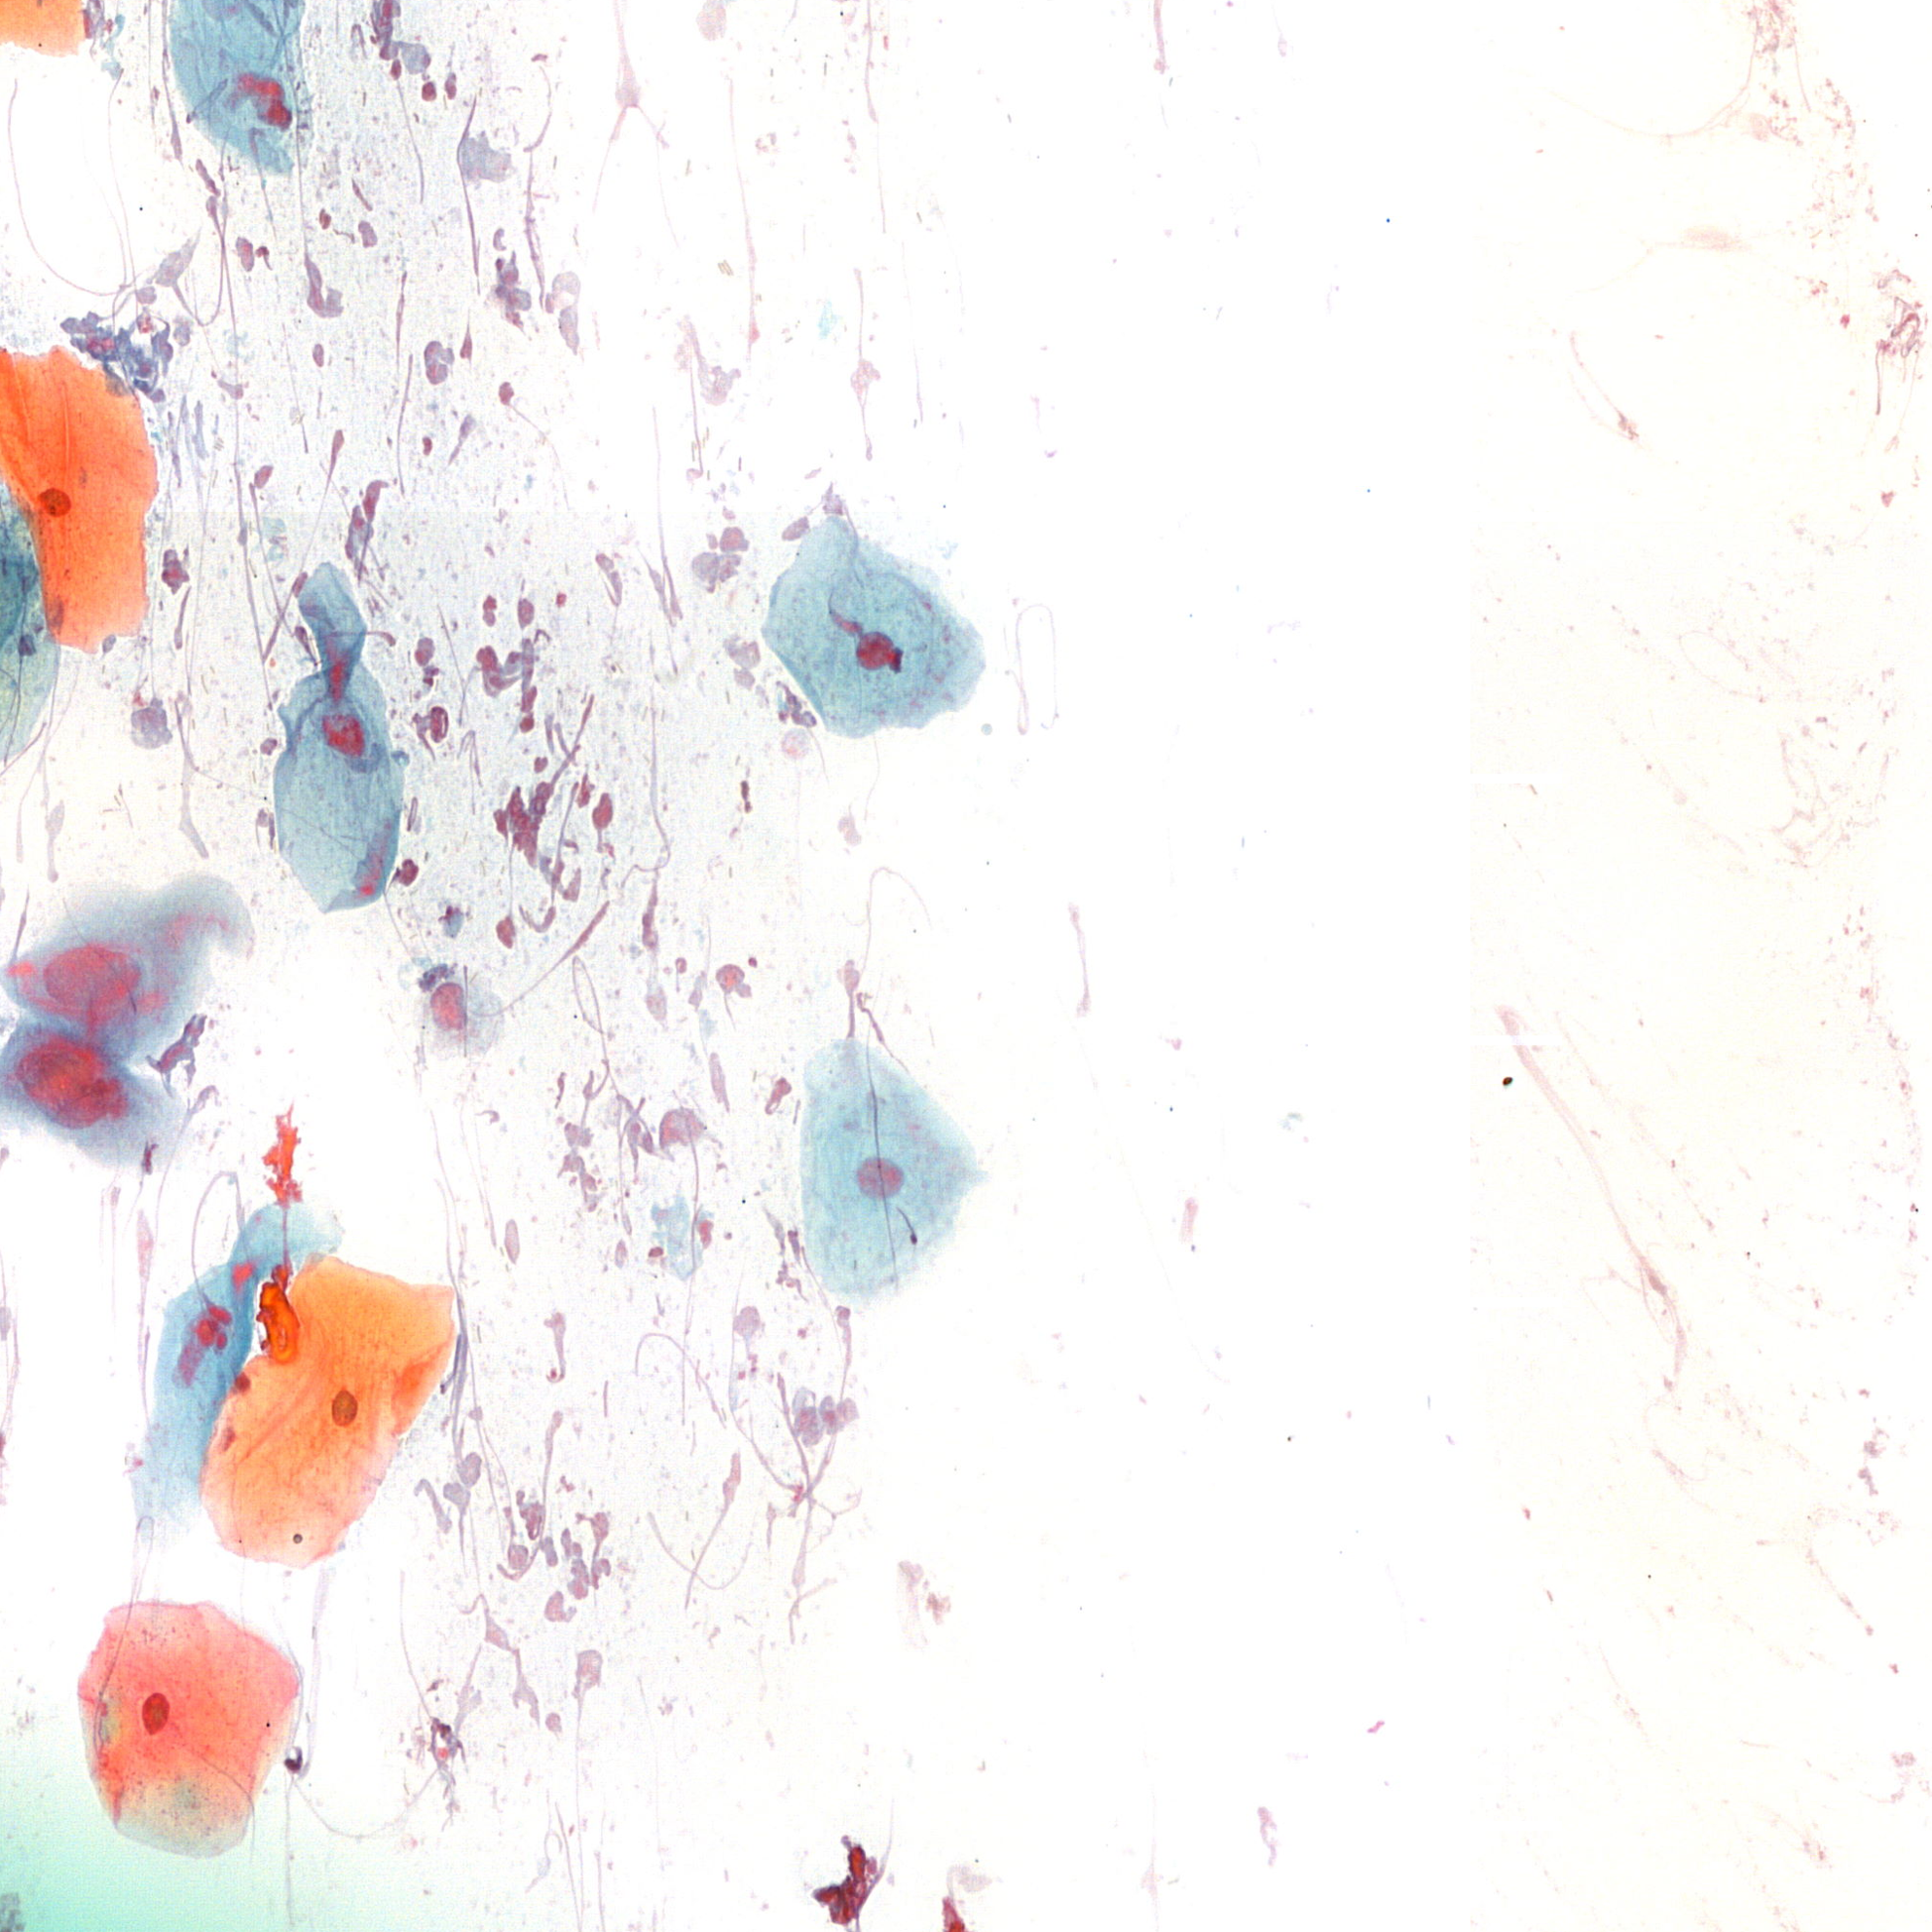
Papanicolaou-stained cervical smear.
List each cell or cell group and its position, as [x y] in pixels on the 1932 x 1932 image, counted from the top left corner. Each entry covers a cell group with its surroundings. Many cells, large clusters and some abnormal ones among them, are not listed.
Epithelial cell abnormality: [151 1024]
Normal cells (NILM): [20 606]; [873 629]; [342 755]; [888 1170]